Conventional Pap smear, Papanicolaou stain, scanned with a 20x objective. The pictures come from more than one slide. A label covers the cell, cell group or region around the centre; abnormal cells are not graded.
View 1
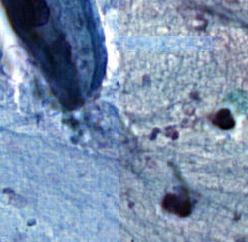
Not suitable for evaluation.
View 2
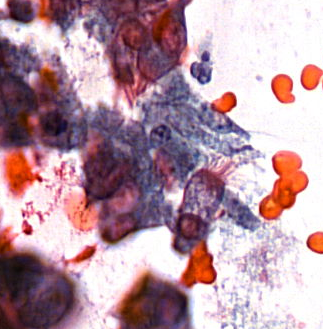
Seen here: not suitable for evaluation.
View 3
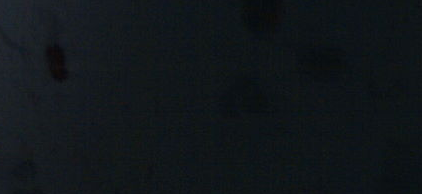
Seen here: not suitable for evaluation.
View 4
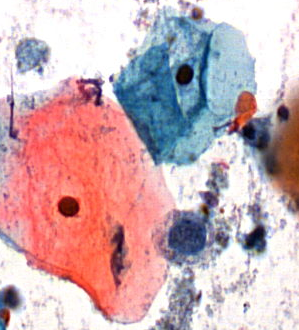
Classified as no epithelial abnormality (NILM).
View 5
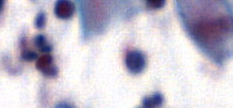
Not suitable for evaluation.